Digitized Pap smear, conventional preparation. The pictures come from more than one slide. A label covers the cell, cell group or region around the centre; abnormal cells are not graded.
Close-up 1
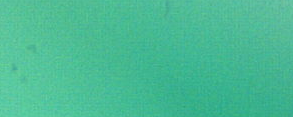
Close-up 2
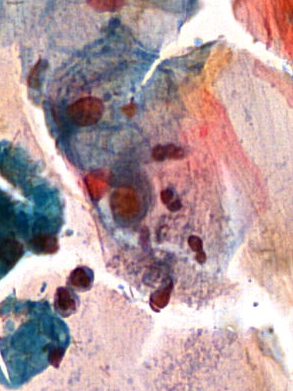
Close-up 1: not suitable for evaluation
Close-up 2: normal cells (NILM)